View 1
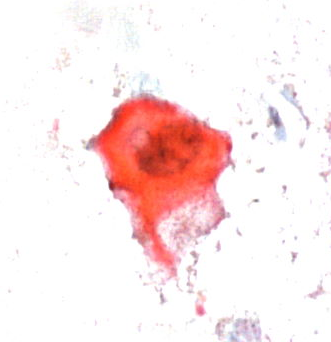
Conventional Pap smear, Papanicolaou stain, scanned with a 20x objective.
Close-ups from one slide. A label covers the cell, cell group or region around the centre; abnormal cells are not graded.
Seen here: abnormal cells (epithelial cell abnormality).
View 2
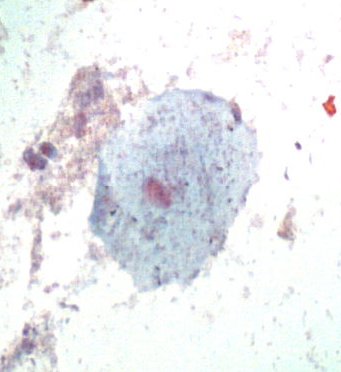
Read as normal, NILM.
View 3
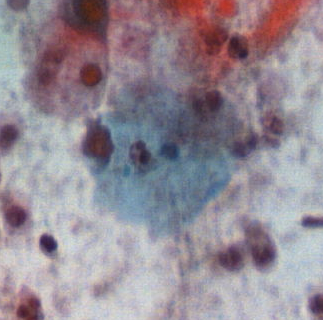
Interpretation: not interpretable.
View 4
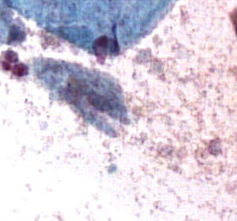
Classified as not interpretable.
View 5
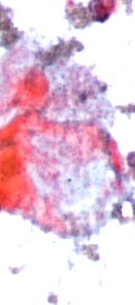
Not interpretable.
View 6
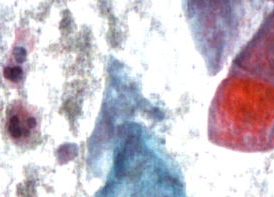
Interpretation: abnormal cells (epithelial cell abnormality).
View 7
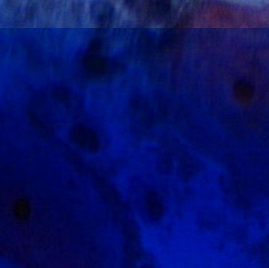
Read as not interpretable.
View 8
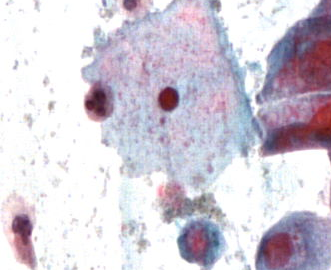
Read as normal, NILM.